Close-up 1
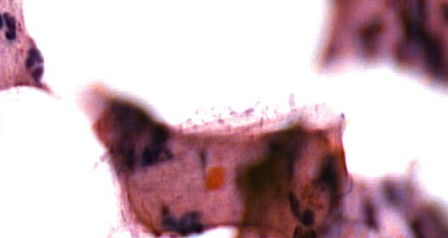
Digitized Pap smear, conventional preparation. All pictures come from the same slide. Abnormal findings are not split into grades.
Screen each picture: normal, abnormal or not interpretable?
Read as not suitable for evaluation.
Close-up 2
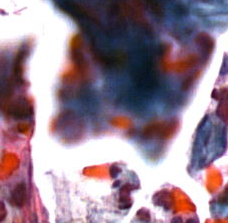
Read as not suitable for evaluation.
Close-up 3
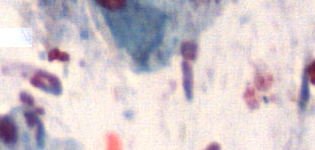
Classified as not suitable for evaluation.
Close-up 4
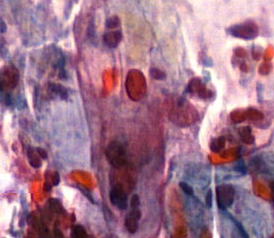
Classified as not suitable for evaluation.
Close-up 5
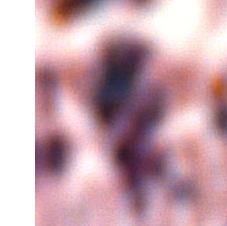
Seen here: not suitable for evaluation.